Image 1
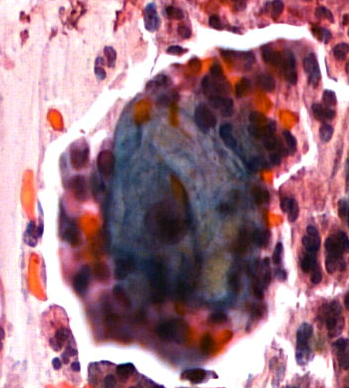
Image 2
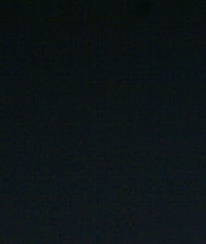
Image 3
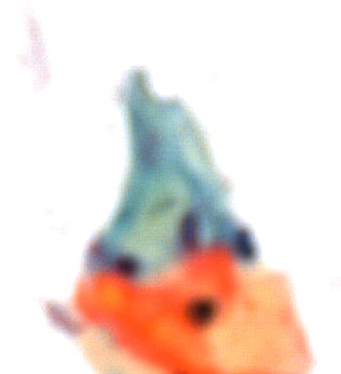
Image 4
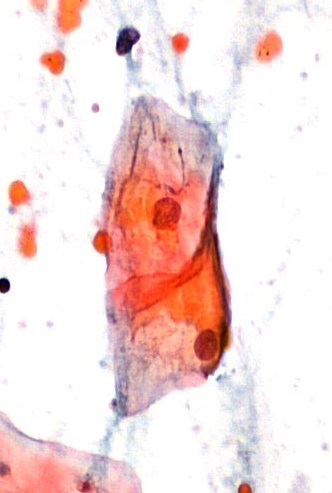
Papanicolaou-stained cervical smear.
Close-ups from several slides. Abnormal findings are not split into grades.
Image 1: not interpretable
Image 2: not interpretable
Image 3: not interpretable
Image 4: no epithelial abnormality (NILM)